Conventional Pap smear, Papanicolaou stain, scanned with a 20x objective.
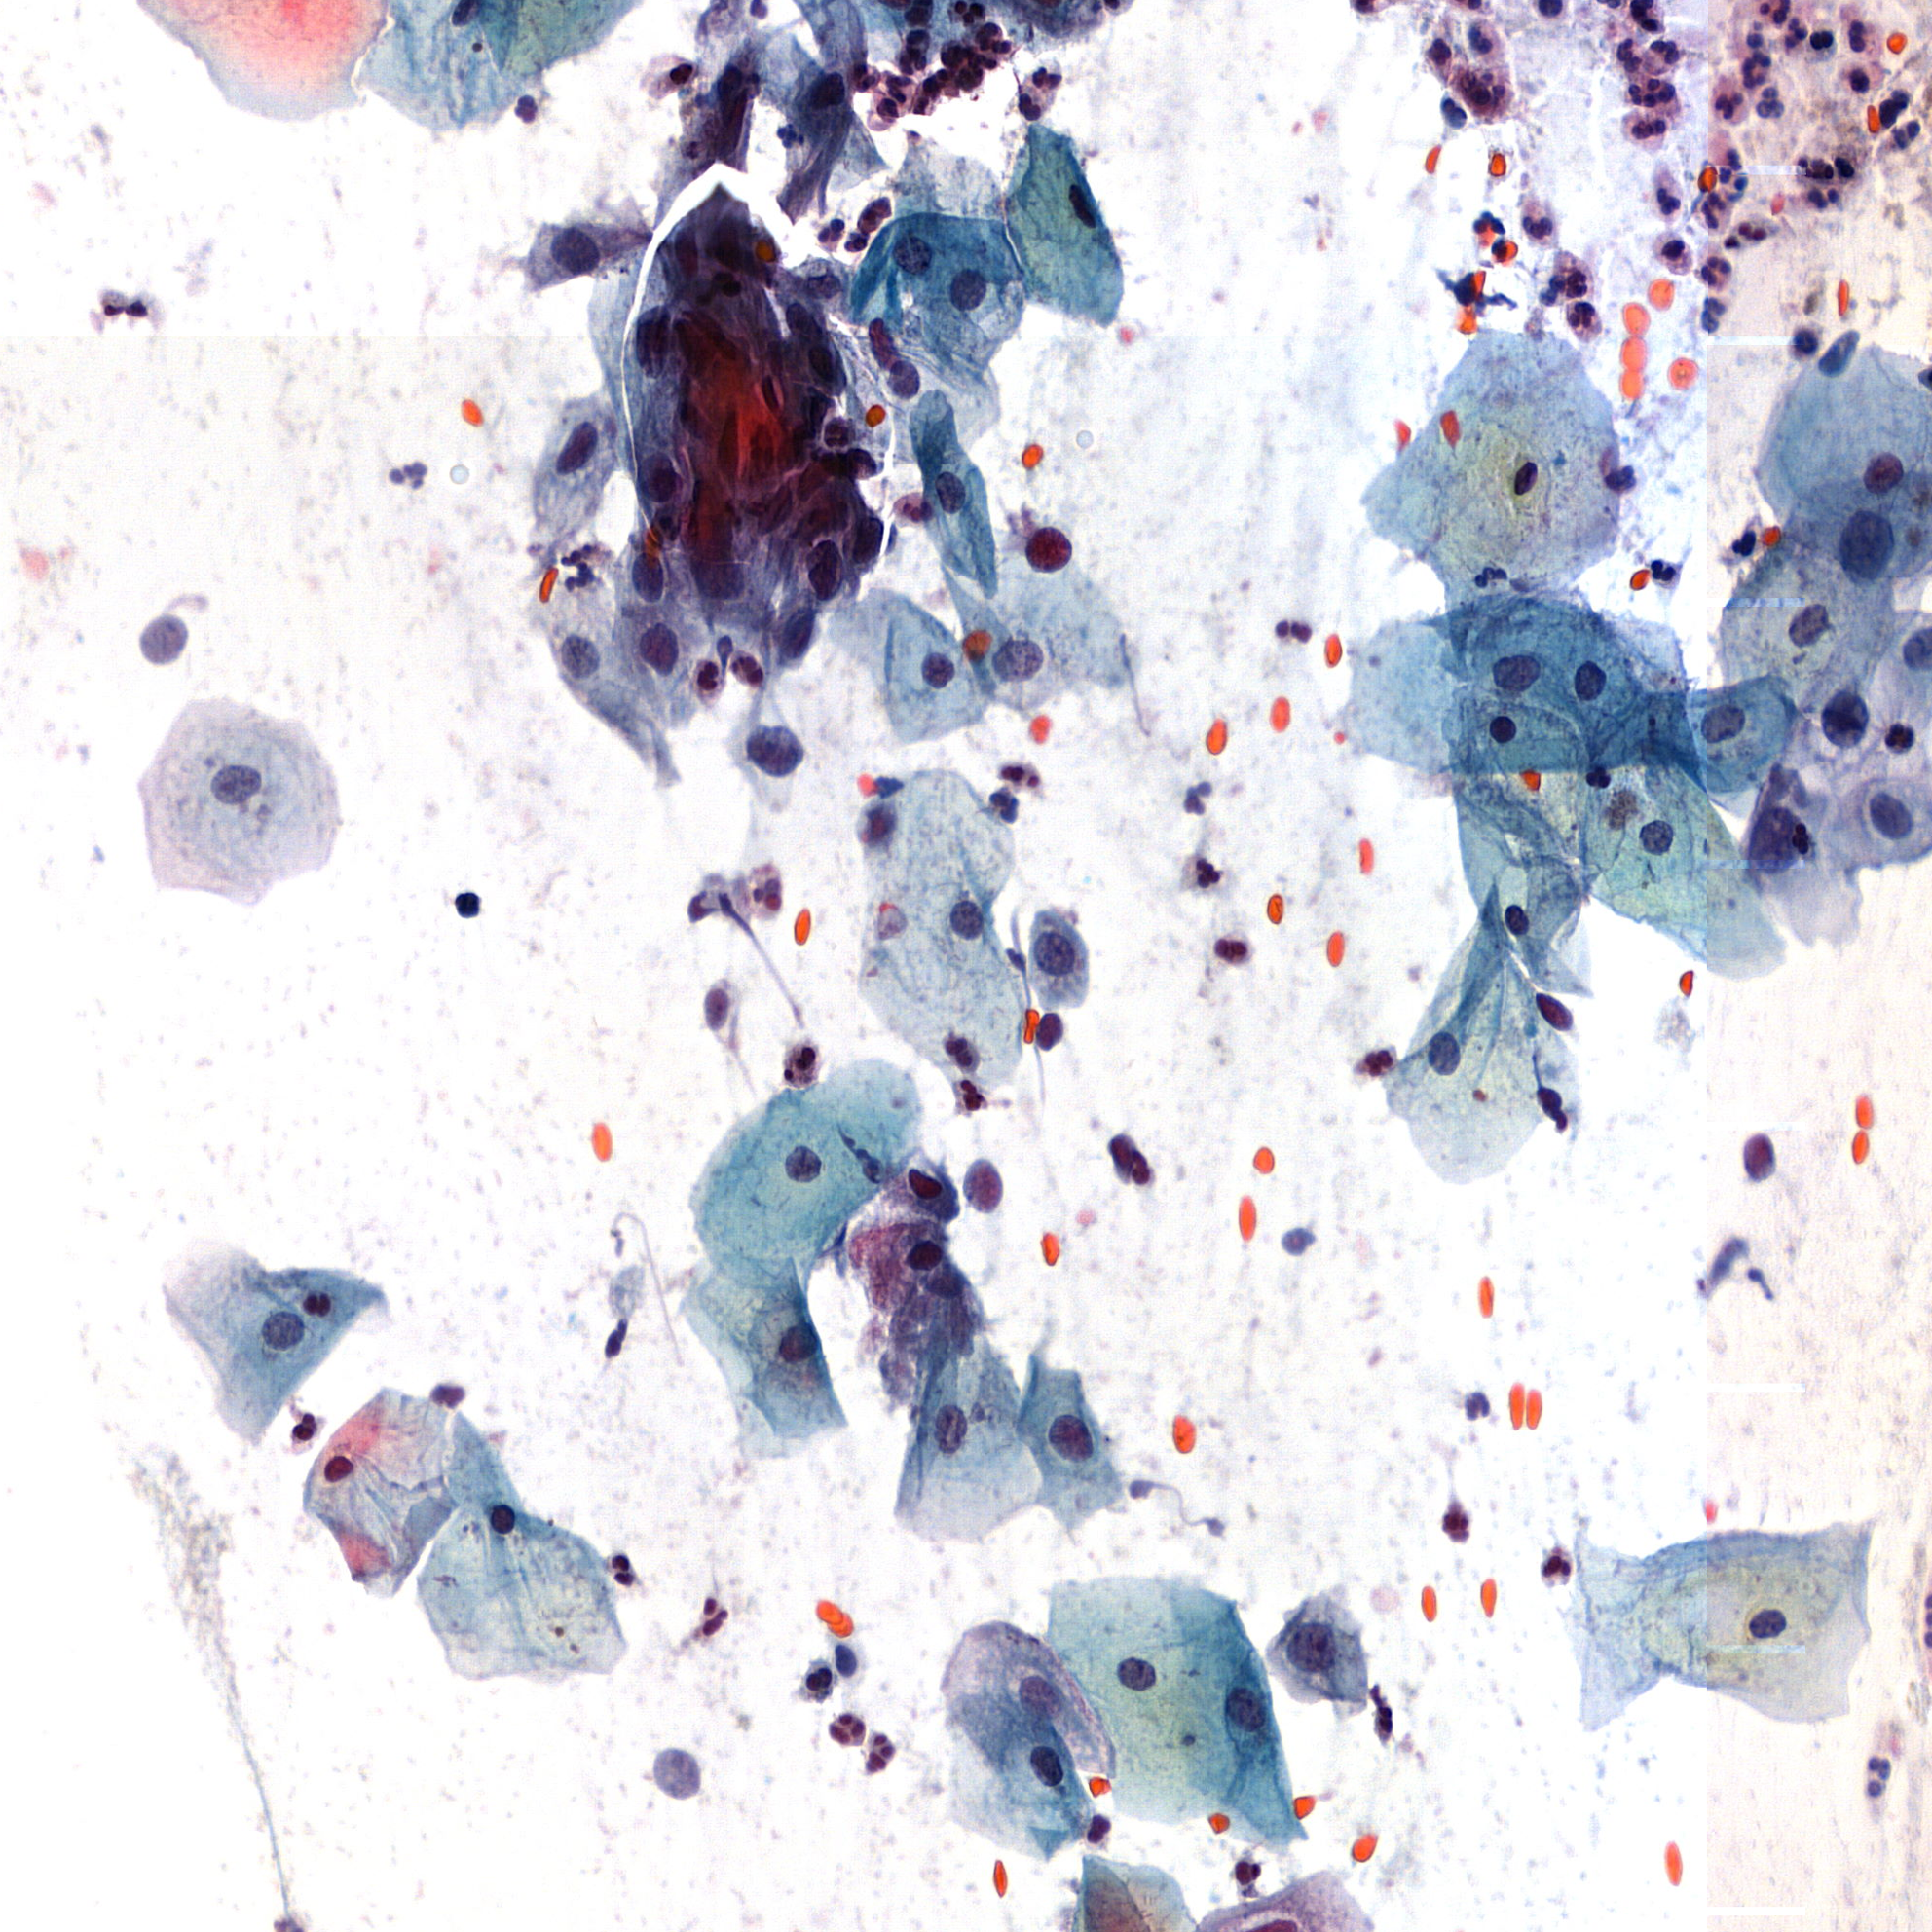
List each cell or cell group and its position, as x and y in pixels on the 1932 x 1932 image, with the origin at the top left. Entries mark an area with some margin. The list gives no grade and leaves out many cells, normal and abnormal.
Abnormal epithelial cells at x=605, y=423
Abnormal epithelial cells at x=644, y=669
No epithelial abnormality (NILM) at x=299, y=1341
No epithelial abnormality (NILM) at x=464, y=1525